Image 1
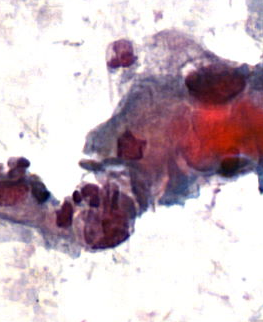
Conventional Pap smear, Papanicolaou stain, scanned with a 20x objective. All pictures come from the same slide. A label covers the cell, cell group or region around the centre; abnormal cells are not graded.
Screening result: abnormal epithelial cells
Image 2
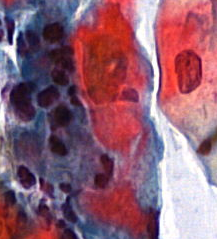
Screening result: normal, NILM
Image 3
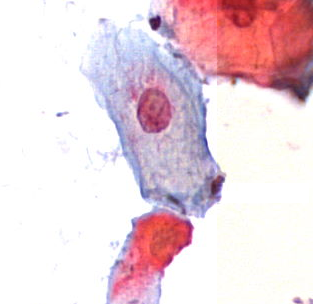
Screening result: normal, NILM
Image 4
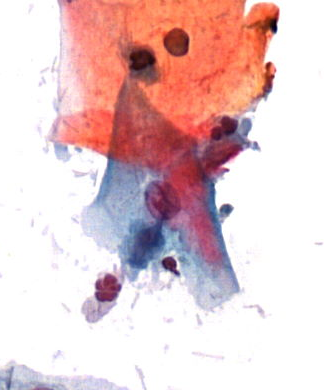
Screening result: normal, NILM
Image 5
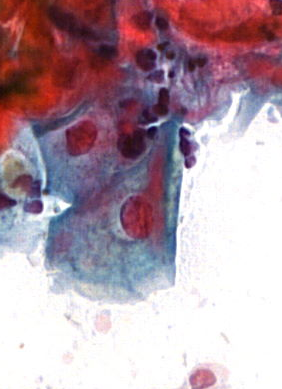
Screening result: normal, NILM
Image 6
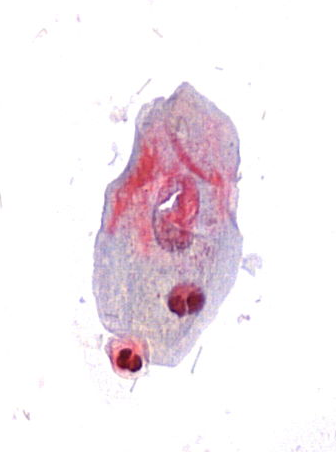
Screening result: abnormal epithelial cells
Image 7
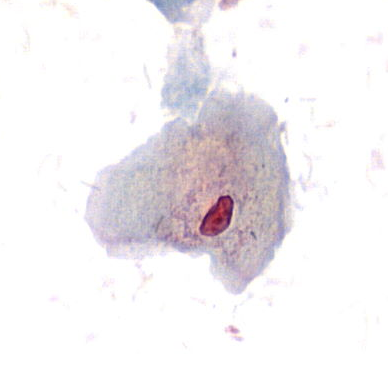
Screening result: normal, NILM
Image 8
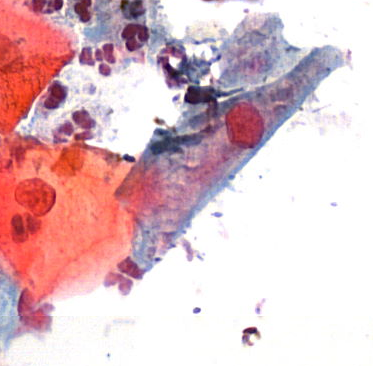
Screening result: normal, NILM